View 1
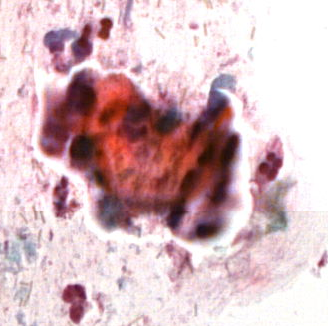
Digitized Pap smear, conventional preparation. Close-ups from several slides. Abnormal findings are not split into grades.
Screening result: not suitable for evaluation
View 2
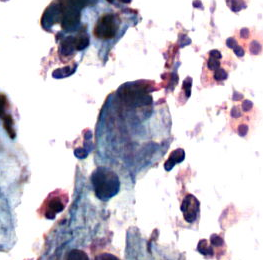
Screening result: normal, NILM
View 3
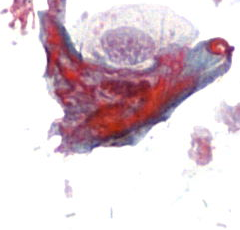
Screening result: abnormal epithelial cells
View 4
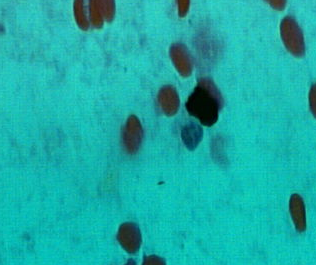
Screening result: not suitable for evaluation
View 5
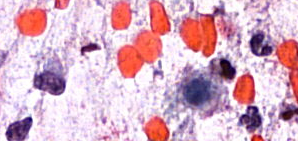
Screening result: not suitable for evaluation